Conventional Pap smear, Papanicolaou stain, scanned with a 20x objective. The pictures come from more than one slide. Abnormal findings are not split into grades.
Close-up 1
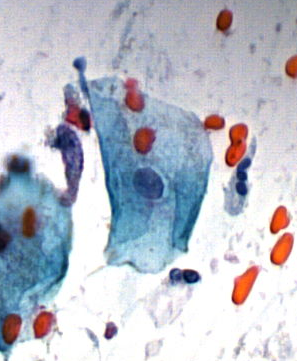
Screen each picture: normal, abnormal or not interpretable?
Interpretation: normal cells (NILM).
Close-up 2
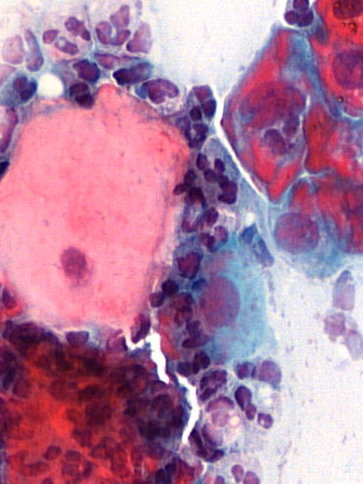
Classified as abnormal epithelial cells.
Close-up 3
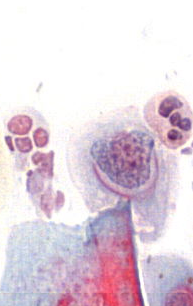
Classified as unsuitable for assessment.
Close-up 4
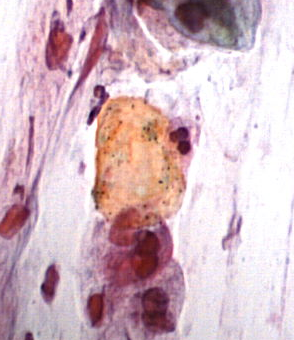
Read as normal cells (NILM).
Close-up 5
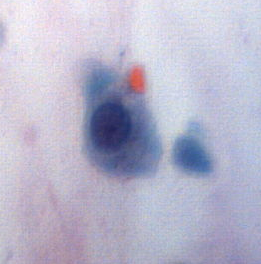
Normal cells (NILM).